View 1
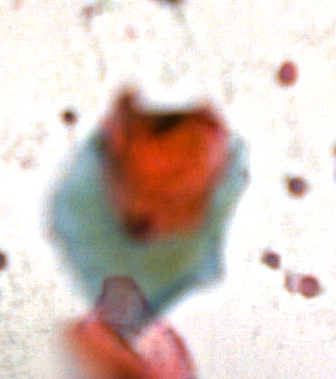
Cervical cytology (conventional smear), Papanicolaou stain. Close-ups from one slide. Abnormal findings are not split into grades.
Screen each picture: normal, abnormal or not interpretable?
Interpretation: not interpretable.
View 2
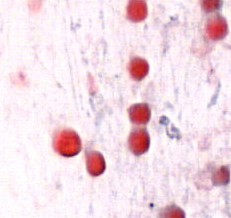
Seen here: not interpretable.
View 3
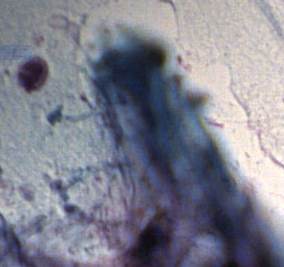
Read as not interpretable.
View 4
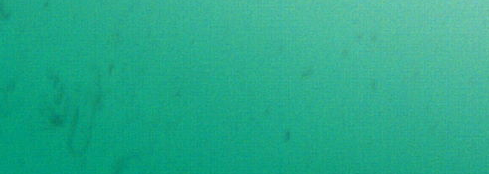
Classified as not interpretable.
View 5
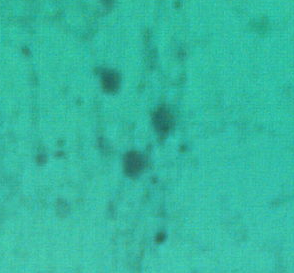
Classified as not interpretable.
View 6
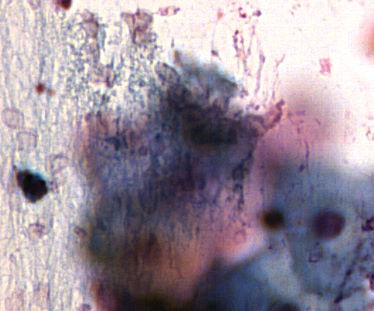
Interpretation: not interpretable.
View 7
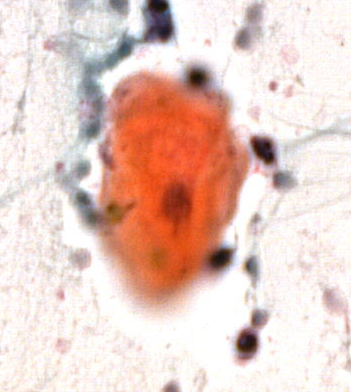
Read as not interpretable.
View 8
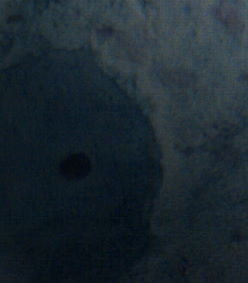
Interpretation: not interpretable.